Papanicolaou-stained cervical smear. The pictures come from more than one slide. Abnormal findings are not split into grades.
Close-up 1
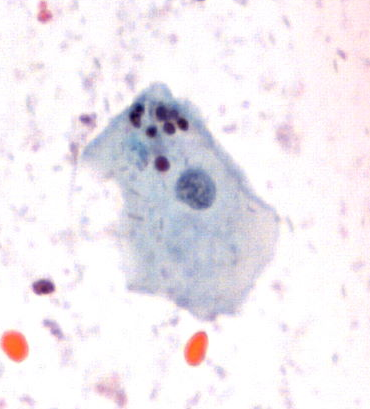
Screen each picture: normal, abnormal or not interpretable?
Read as negative for intraepithelial lesion or malignancy (NILM).
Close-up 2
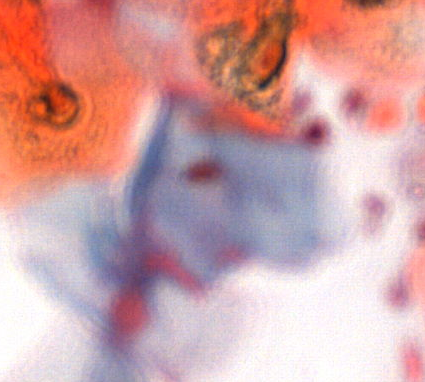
Unsuitable for assessment.
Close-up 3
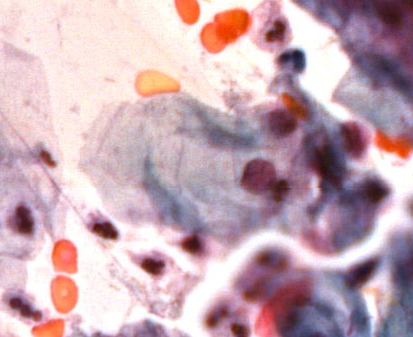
Unsuitable for assessment.
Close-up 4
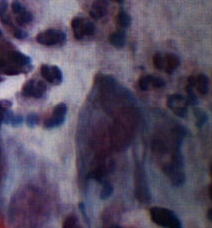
Seen here: abnormal epithelial cells.
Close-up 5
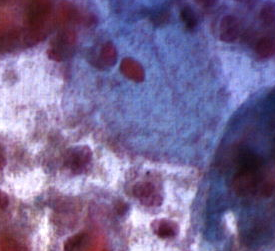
Read as negative for intraepithelial lesion or malignancy (NILM).